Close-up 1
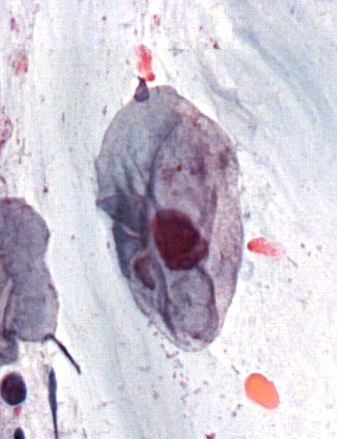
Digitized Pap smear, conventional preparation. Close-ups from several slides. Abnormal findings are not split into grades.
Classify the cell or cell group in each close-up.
Read as abnormal epithelial cells.
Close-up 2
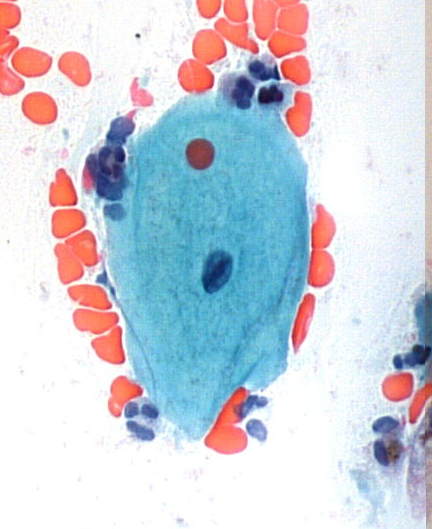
Seen here: no epithelial abnormality (NILM).
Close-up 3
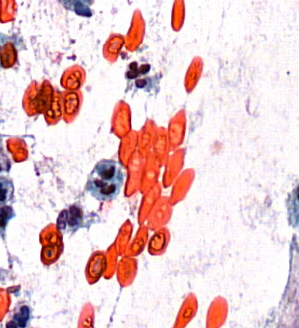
Seen here: unsuitable for assessment.
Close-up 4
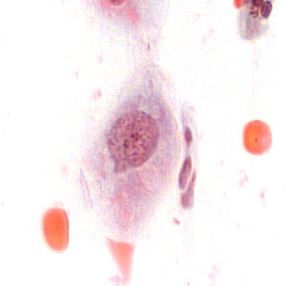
Interpretation: abnormal epithelial cells.